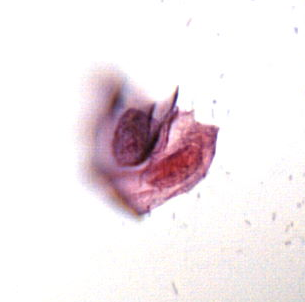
Papanicolaou-stained cervical smear.
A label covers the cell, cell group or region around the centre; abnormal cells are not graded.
Abnormal epithelial cells.